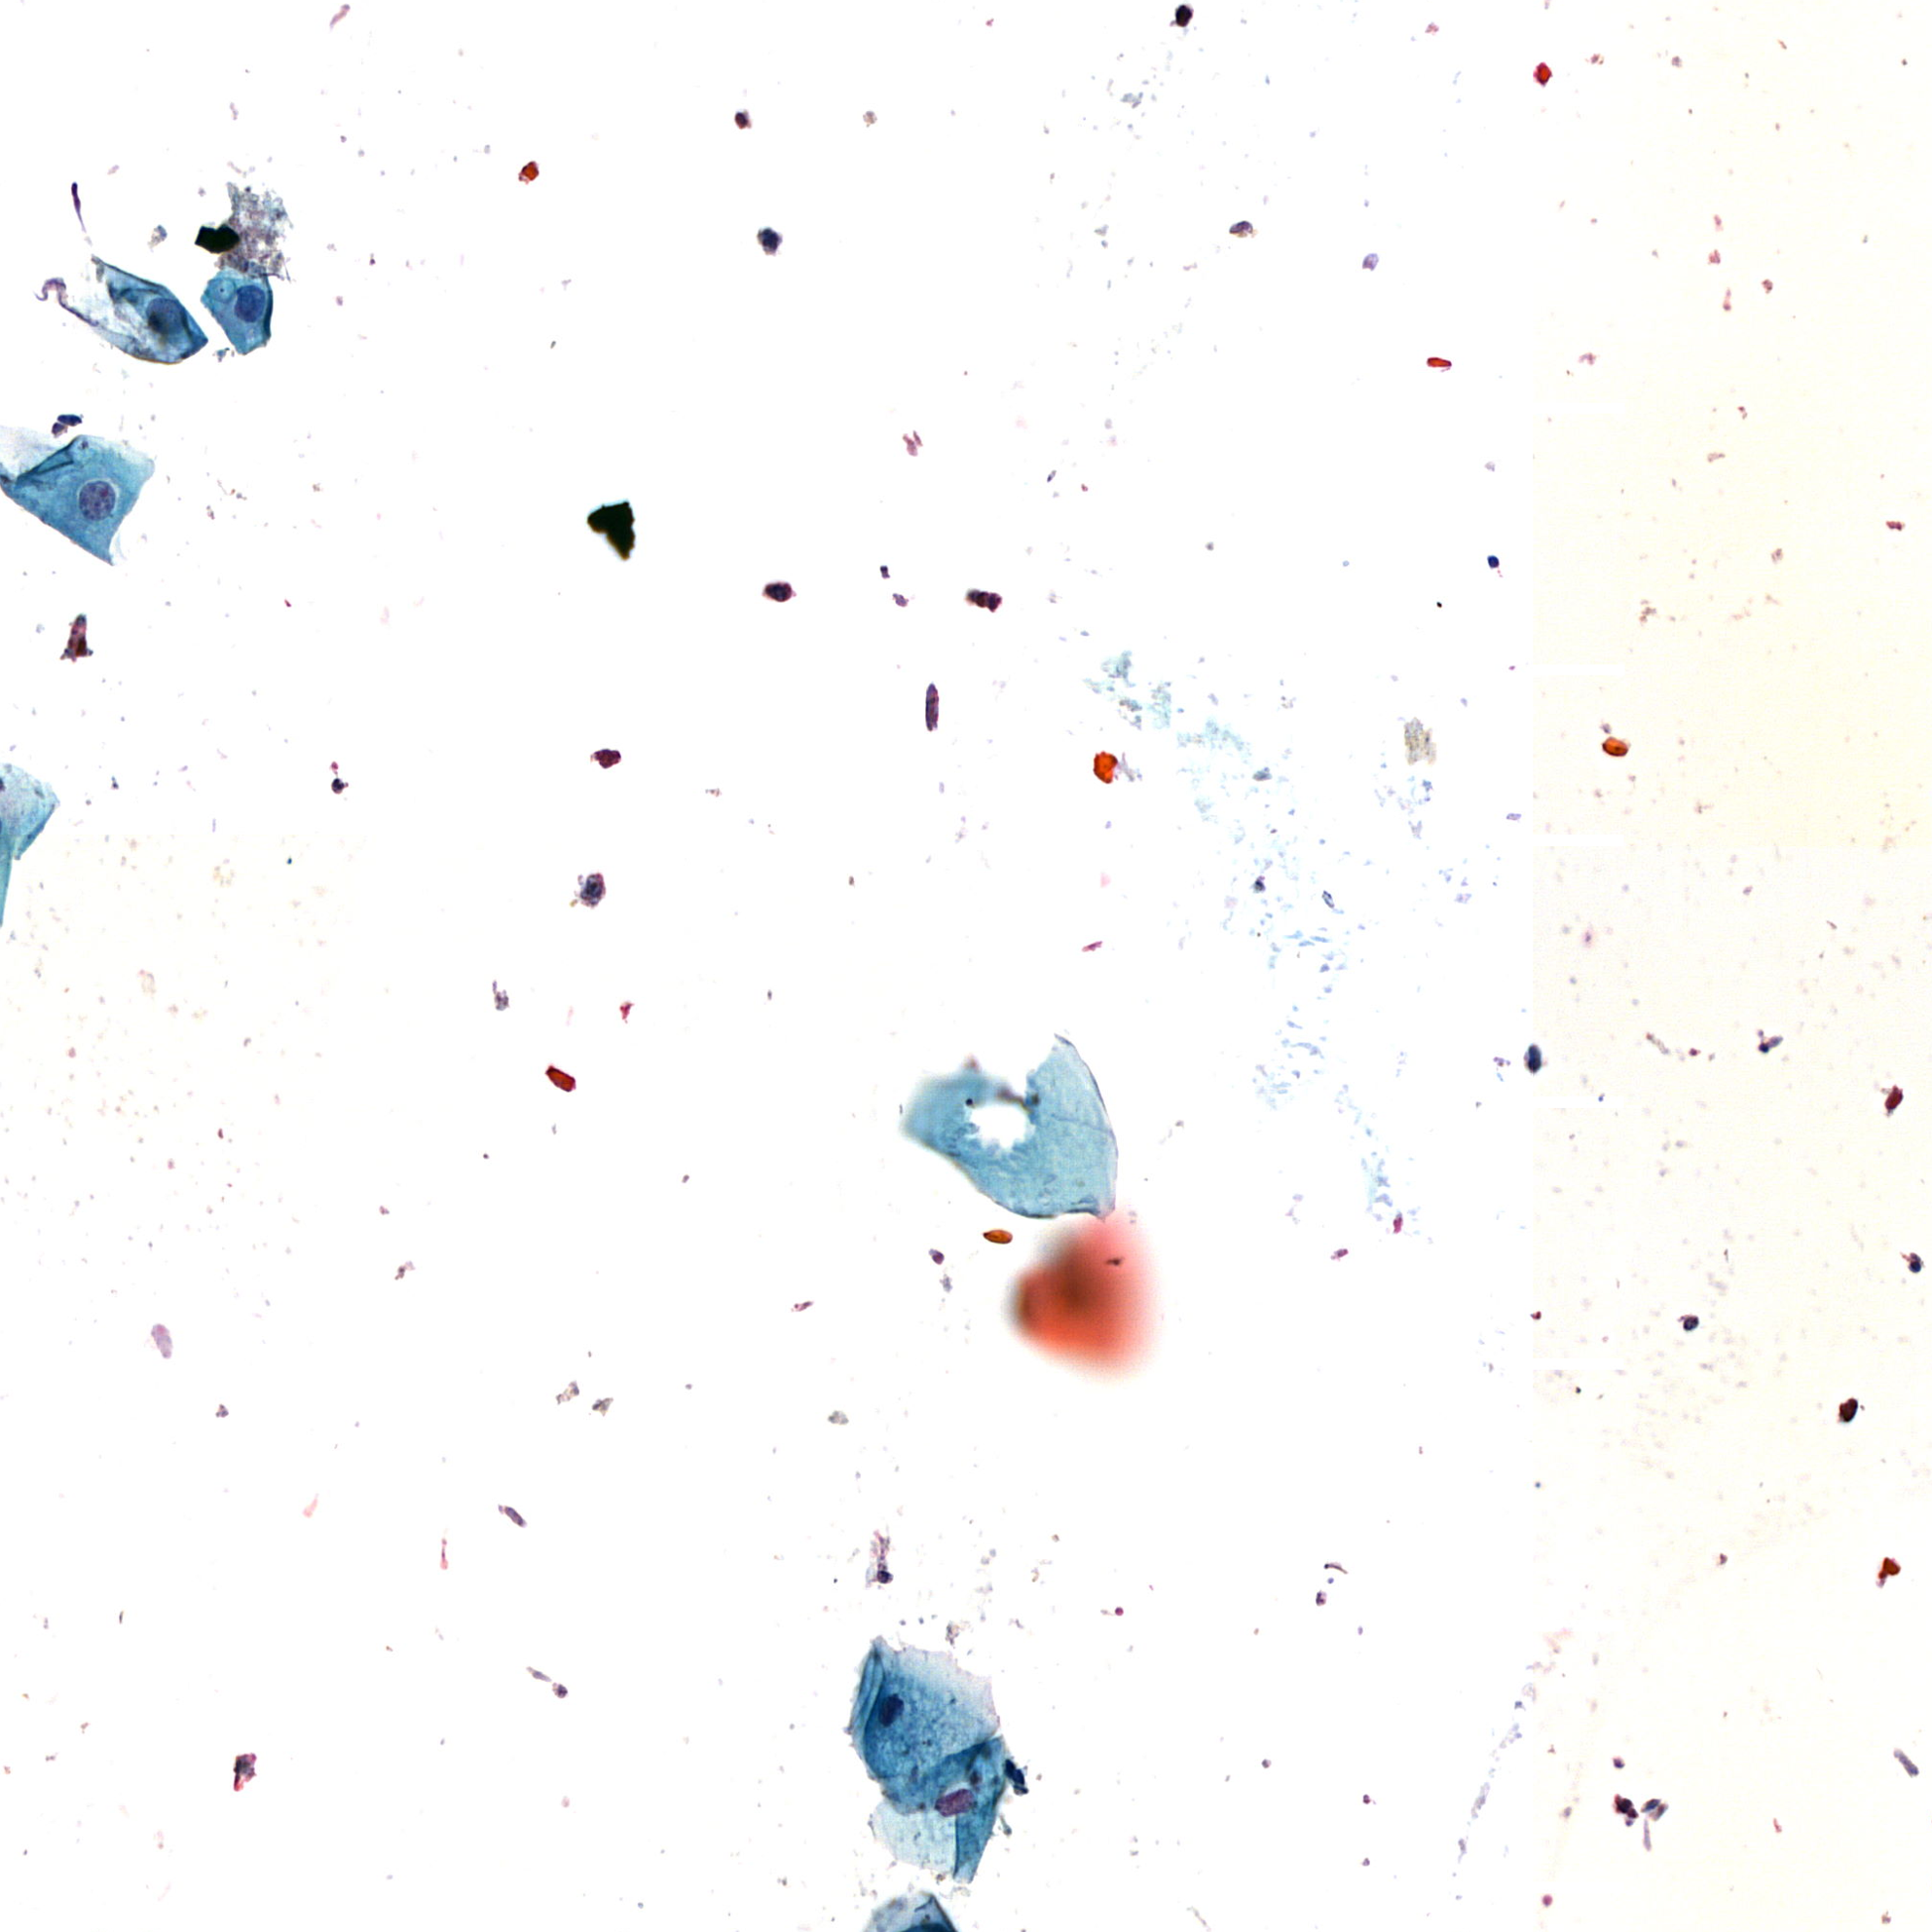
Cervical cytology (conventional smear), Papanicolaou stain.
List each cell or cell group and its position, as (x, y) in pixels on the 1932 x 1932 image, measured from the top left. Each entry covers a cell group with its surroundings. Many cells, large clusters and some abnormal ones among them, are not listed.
Epithelial cell abnormality: (242, 307); (144, 311); (66, 496)
No epithelial abnormality (NILM): (929, 1747)